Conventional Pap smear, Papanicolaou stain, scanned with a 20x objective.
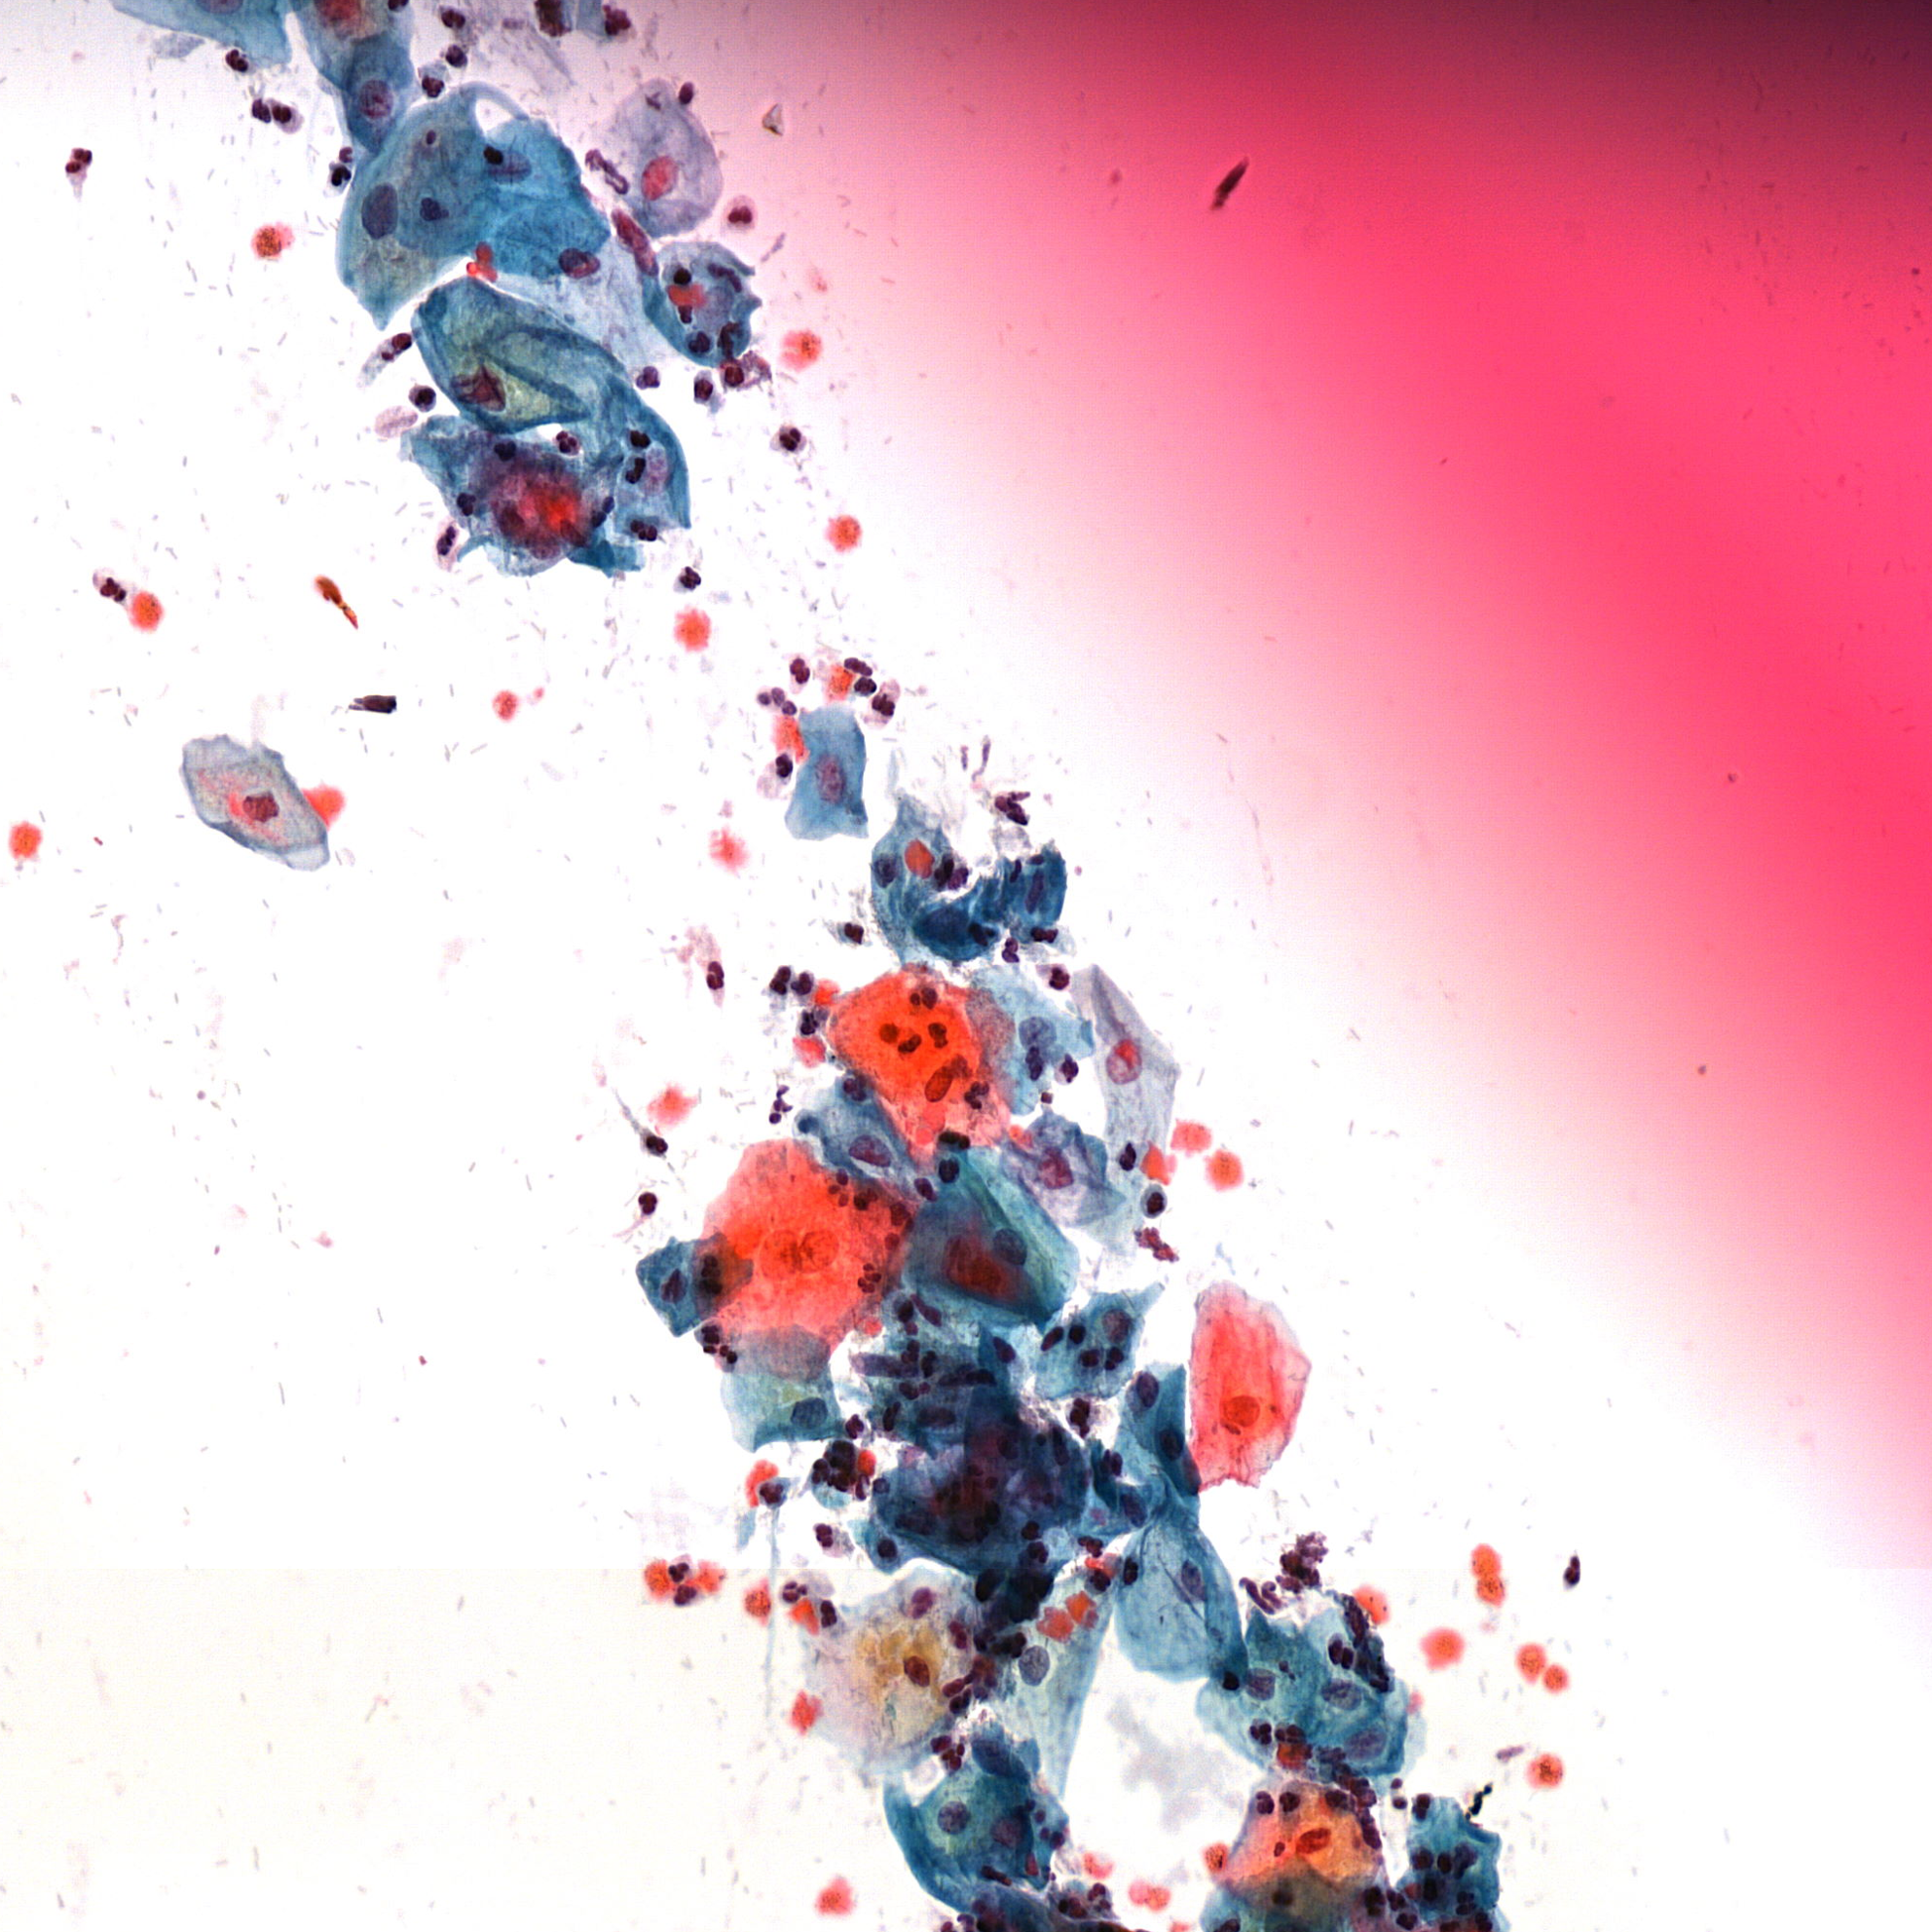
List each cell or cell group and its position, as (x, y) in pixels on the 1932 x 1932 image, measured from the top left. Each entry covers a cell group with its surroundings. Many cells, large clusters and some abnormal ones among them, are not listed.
Abnormal cells (epithelial cell abnormality): (553, 427); (829, 772); (970, 891); (738, 1339)
No epithelial abnormality (NILM): (980, 1812); (1447, 1874)